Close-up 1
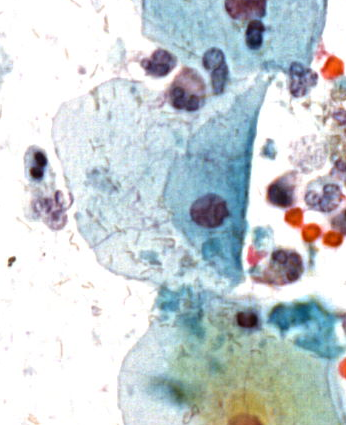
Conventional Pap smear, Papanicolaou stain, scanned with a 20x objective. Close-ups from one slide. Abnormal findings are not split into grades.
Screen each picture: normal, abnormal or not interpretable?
Interpretation: normal, NILM.
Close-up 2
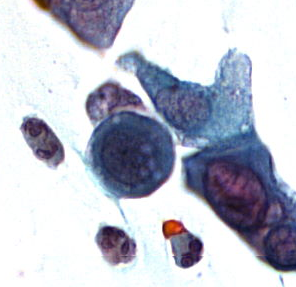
Classified as abnormal epithelial cells.
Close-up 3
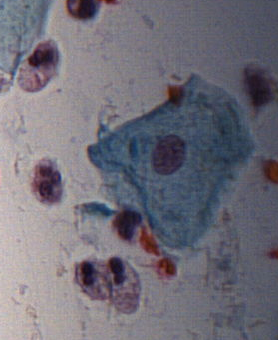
Read as normal, NILM.
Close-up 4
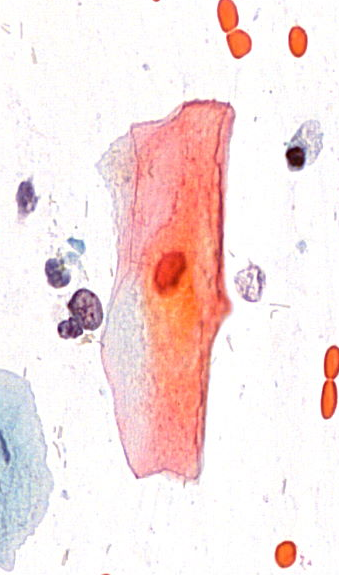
Seen here: normal, NILM.
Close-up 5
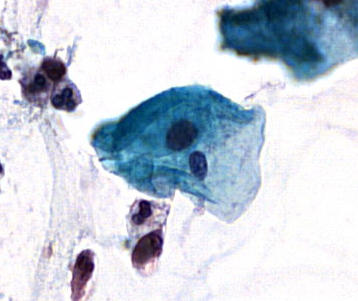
Interpretation: normal, NILM.
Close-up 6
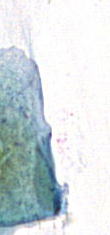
Classified as not suitable for evaluation.
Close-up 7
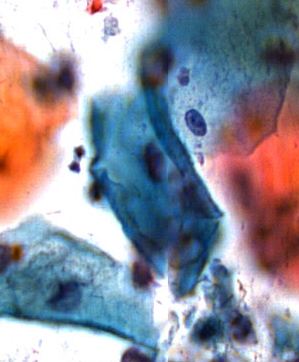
Read as normal, NILM.
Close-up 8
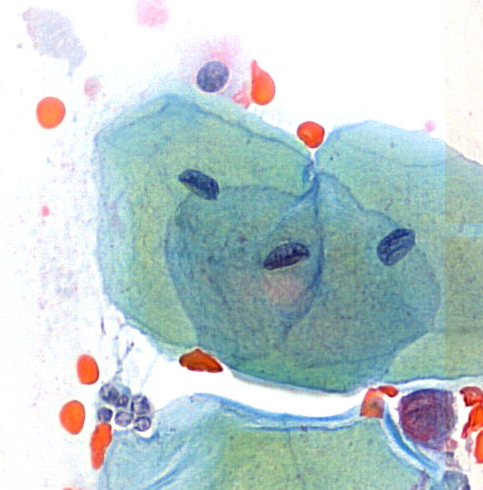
Classified as normal, NILM.